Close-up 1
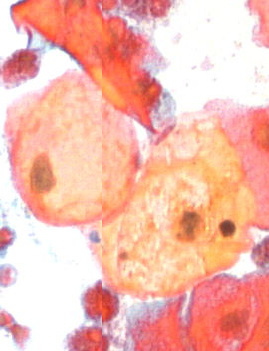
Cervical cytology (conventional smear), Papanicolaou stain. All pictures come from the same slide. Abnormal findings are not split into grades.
Screening result: normal cells (NILM)
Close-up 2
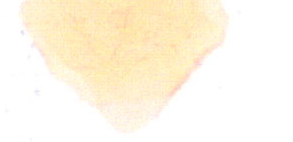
Screening result: unsuitable for assessment
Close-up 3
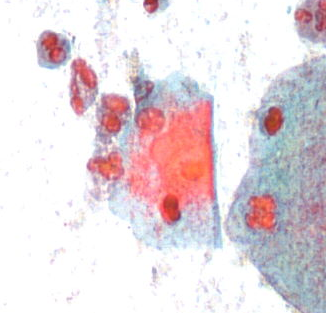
Screening result: unsuitable for assessment
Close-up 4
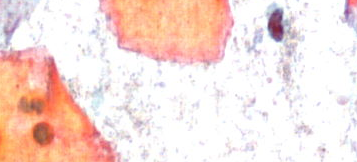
Screening result: unsuitable for assessment
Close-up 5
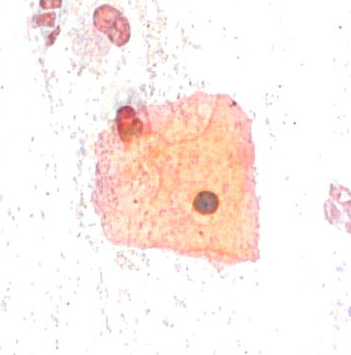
Screening result: normal cells (NILM)